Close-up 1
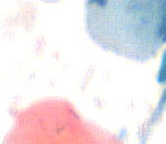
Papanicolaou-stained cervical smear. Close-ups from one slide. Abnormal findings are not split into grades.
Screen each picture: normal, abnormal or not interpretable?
Seen here: unsuitable for assessment.
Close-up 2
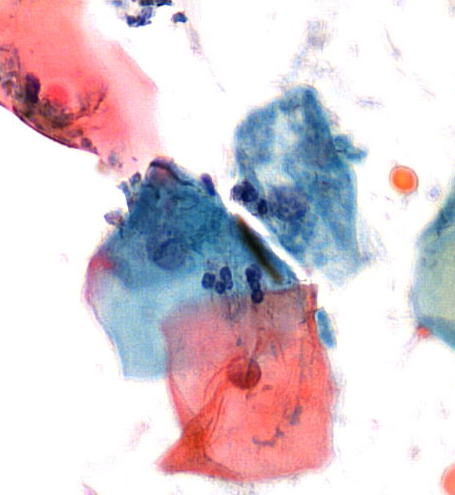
Seen here: normal cells (NILM).
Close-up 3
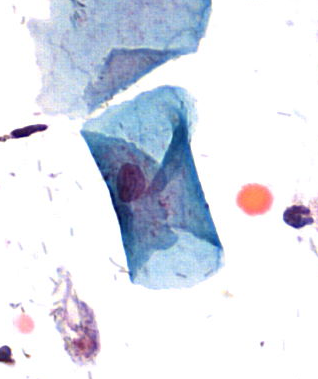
Interpretation: normal cells (NILM).
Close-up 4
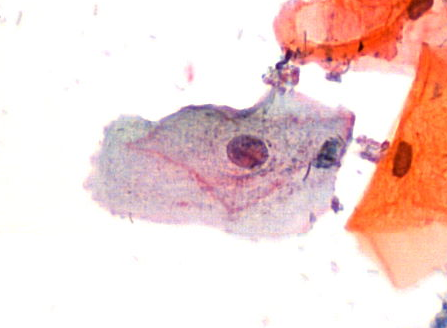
Read as normal cells (NILM).
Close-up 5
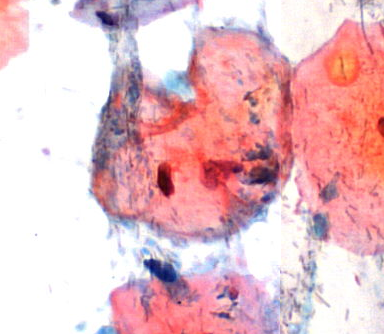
Normal cells (NILM).